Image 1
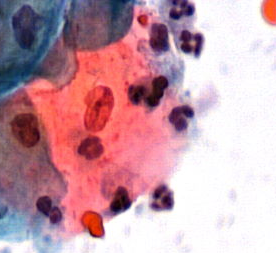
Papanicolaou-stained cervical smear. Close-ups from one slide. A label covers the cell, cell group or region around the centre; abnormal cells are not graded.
Read as normal, NILM.
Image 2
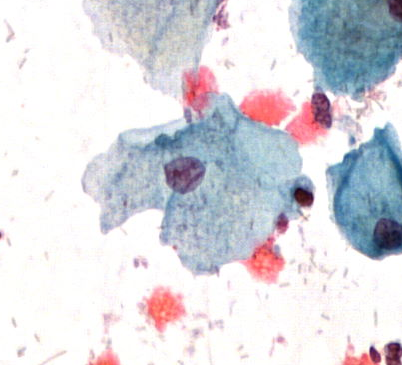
Read as normal, NILM.
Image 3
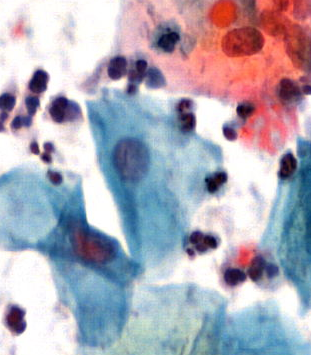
Classified as normal, NILM.
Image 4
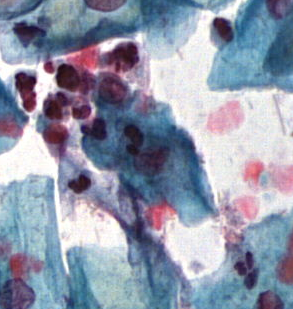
Normal, NILM.
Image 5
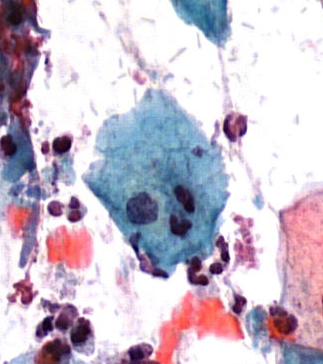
Read as normal, NILM.
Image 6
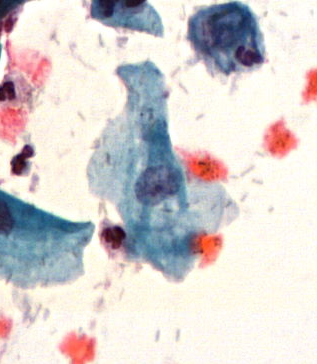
Interpretation: normal, NILM.
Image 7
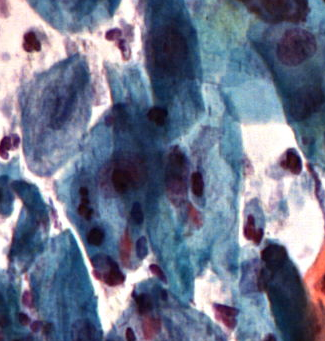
Normal, NILM.
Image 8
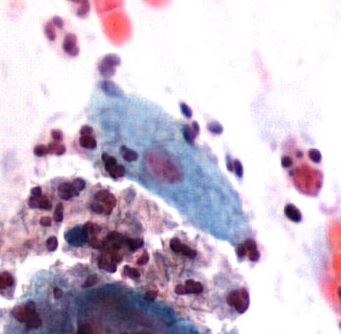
Seen here: normal, NILM.